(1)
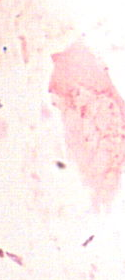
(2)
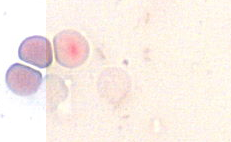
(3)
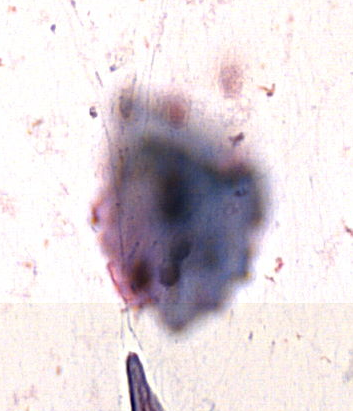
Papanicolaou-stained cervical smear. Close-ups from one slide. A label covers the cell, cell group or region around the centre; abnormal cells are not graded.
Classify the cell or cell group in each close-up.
Image 1: unsuitable for assessment
Image 2: unsuitable for assessment
Image 3: unsuitable for assessment